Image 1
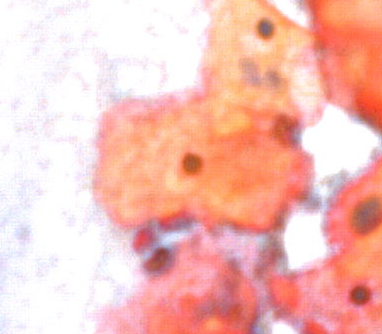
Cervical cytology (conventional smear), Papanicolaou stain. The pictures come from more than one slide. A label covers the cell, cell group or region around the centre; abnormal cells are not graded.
Read as normal, NILM.
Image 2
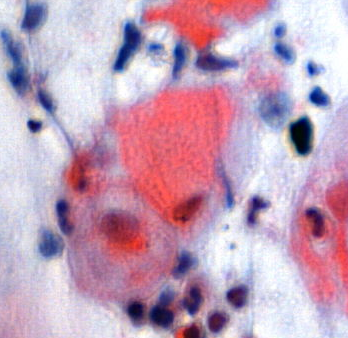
Unsuitable for assessment.
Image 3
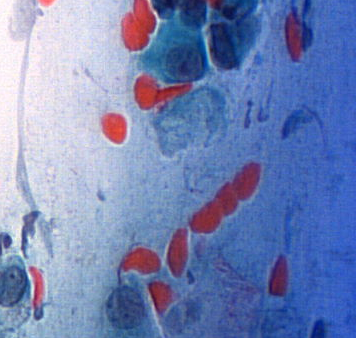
Seen here: unsuitable for assessment.
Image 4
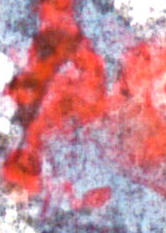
Interpretation: unsuitable for assessment.